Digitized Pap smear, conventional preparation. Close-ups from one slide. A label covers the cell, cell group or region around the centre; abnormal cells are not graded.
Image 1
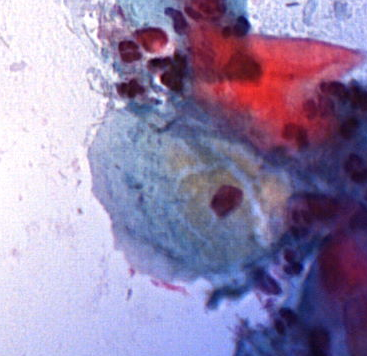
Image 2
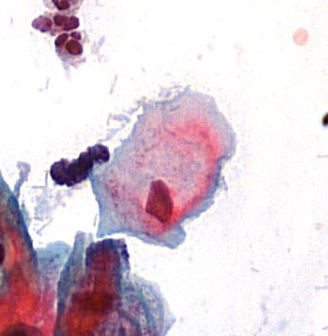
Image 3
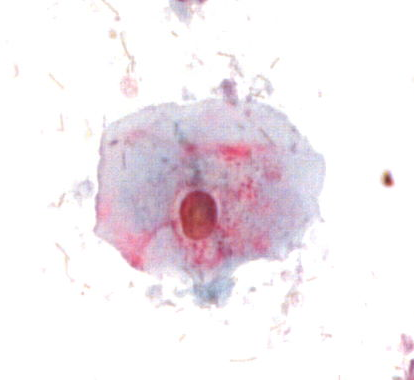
Image 1: no epithelial abnormality (NILM)
Image 2: no epithelial abnormality (NILM)
Image 3: no epithelial abnormality (NILM)